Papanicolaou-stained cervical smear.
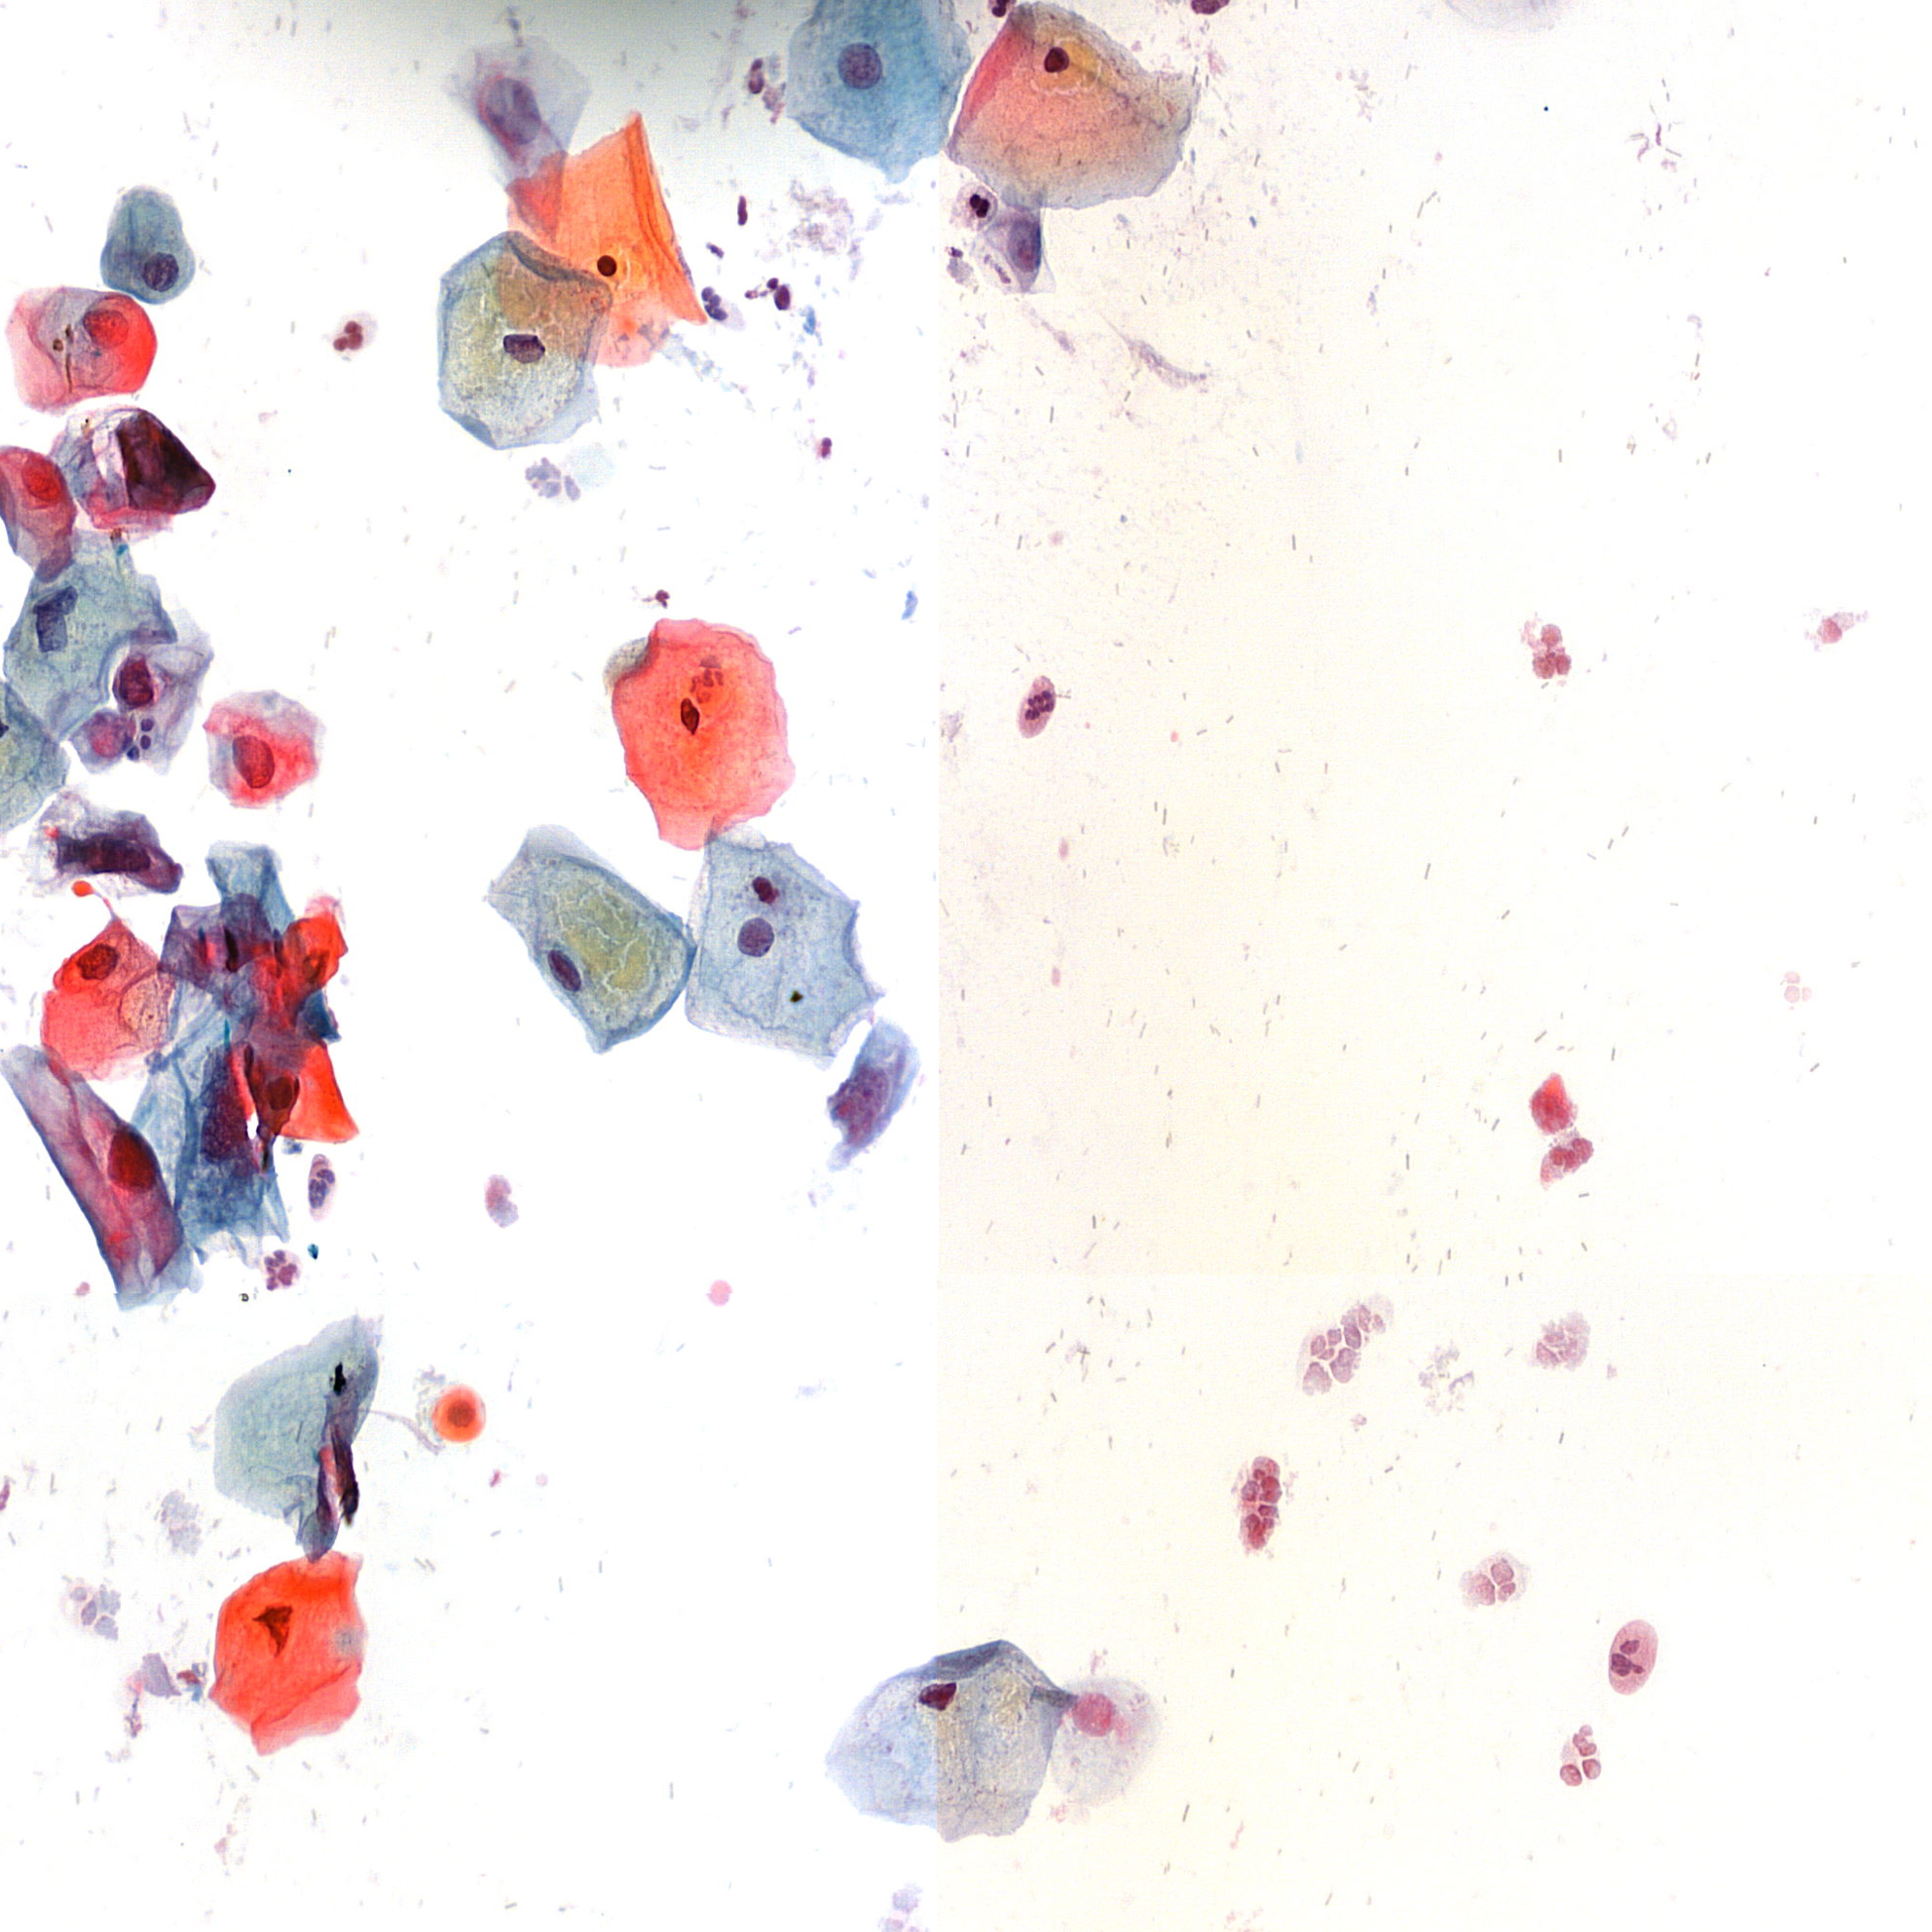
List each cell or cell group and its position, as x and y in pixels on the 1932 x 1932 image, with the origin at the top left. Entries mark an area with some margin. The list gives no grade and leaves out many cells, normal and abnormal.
Abnormal epithelial cells: x=98, y=333; x=271, y=761; x=278, y=1041
No epithelial abnormality (NILM): x=576, y=248; x=553, y=969; x=289, y=1653